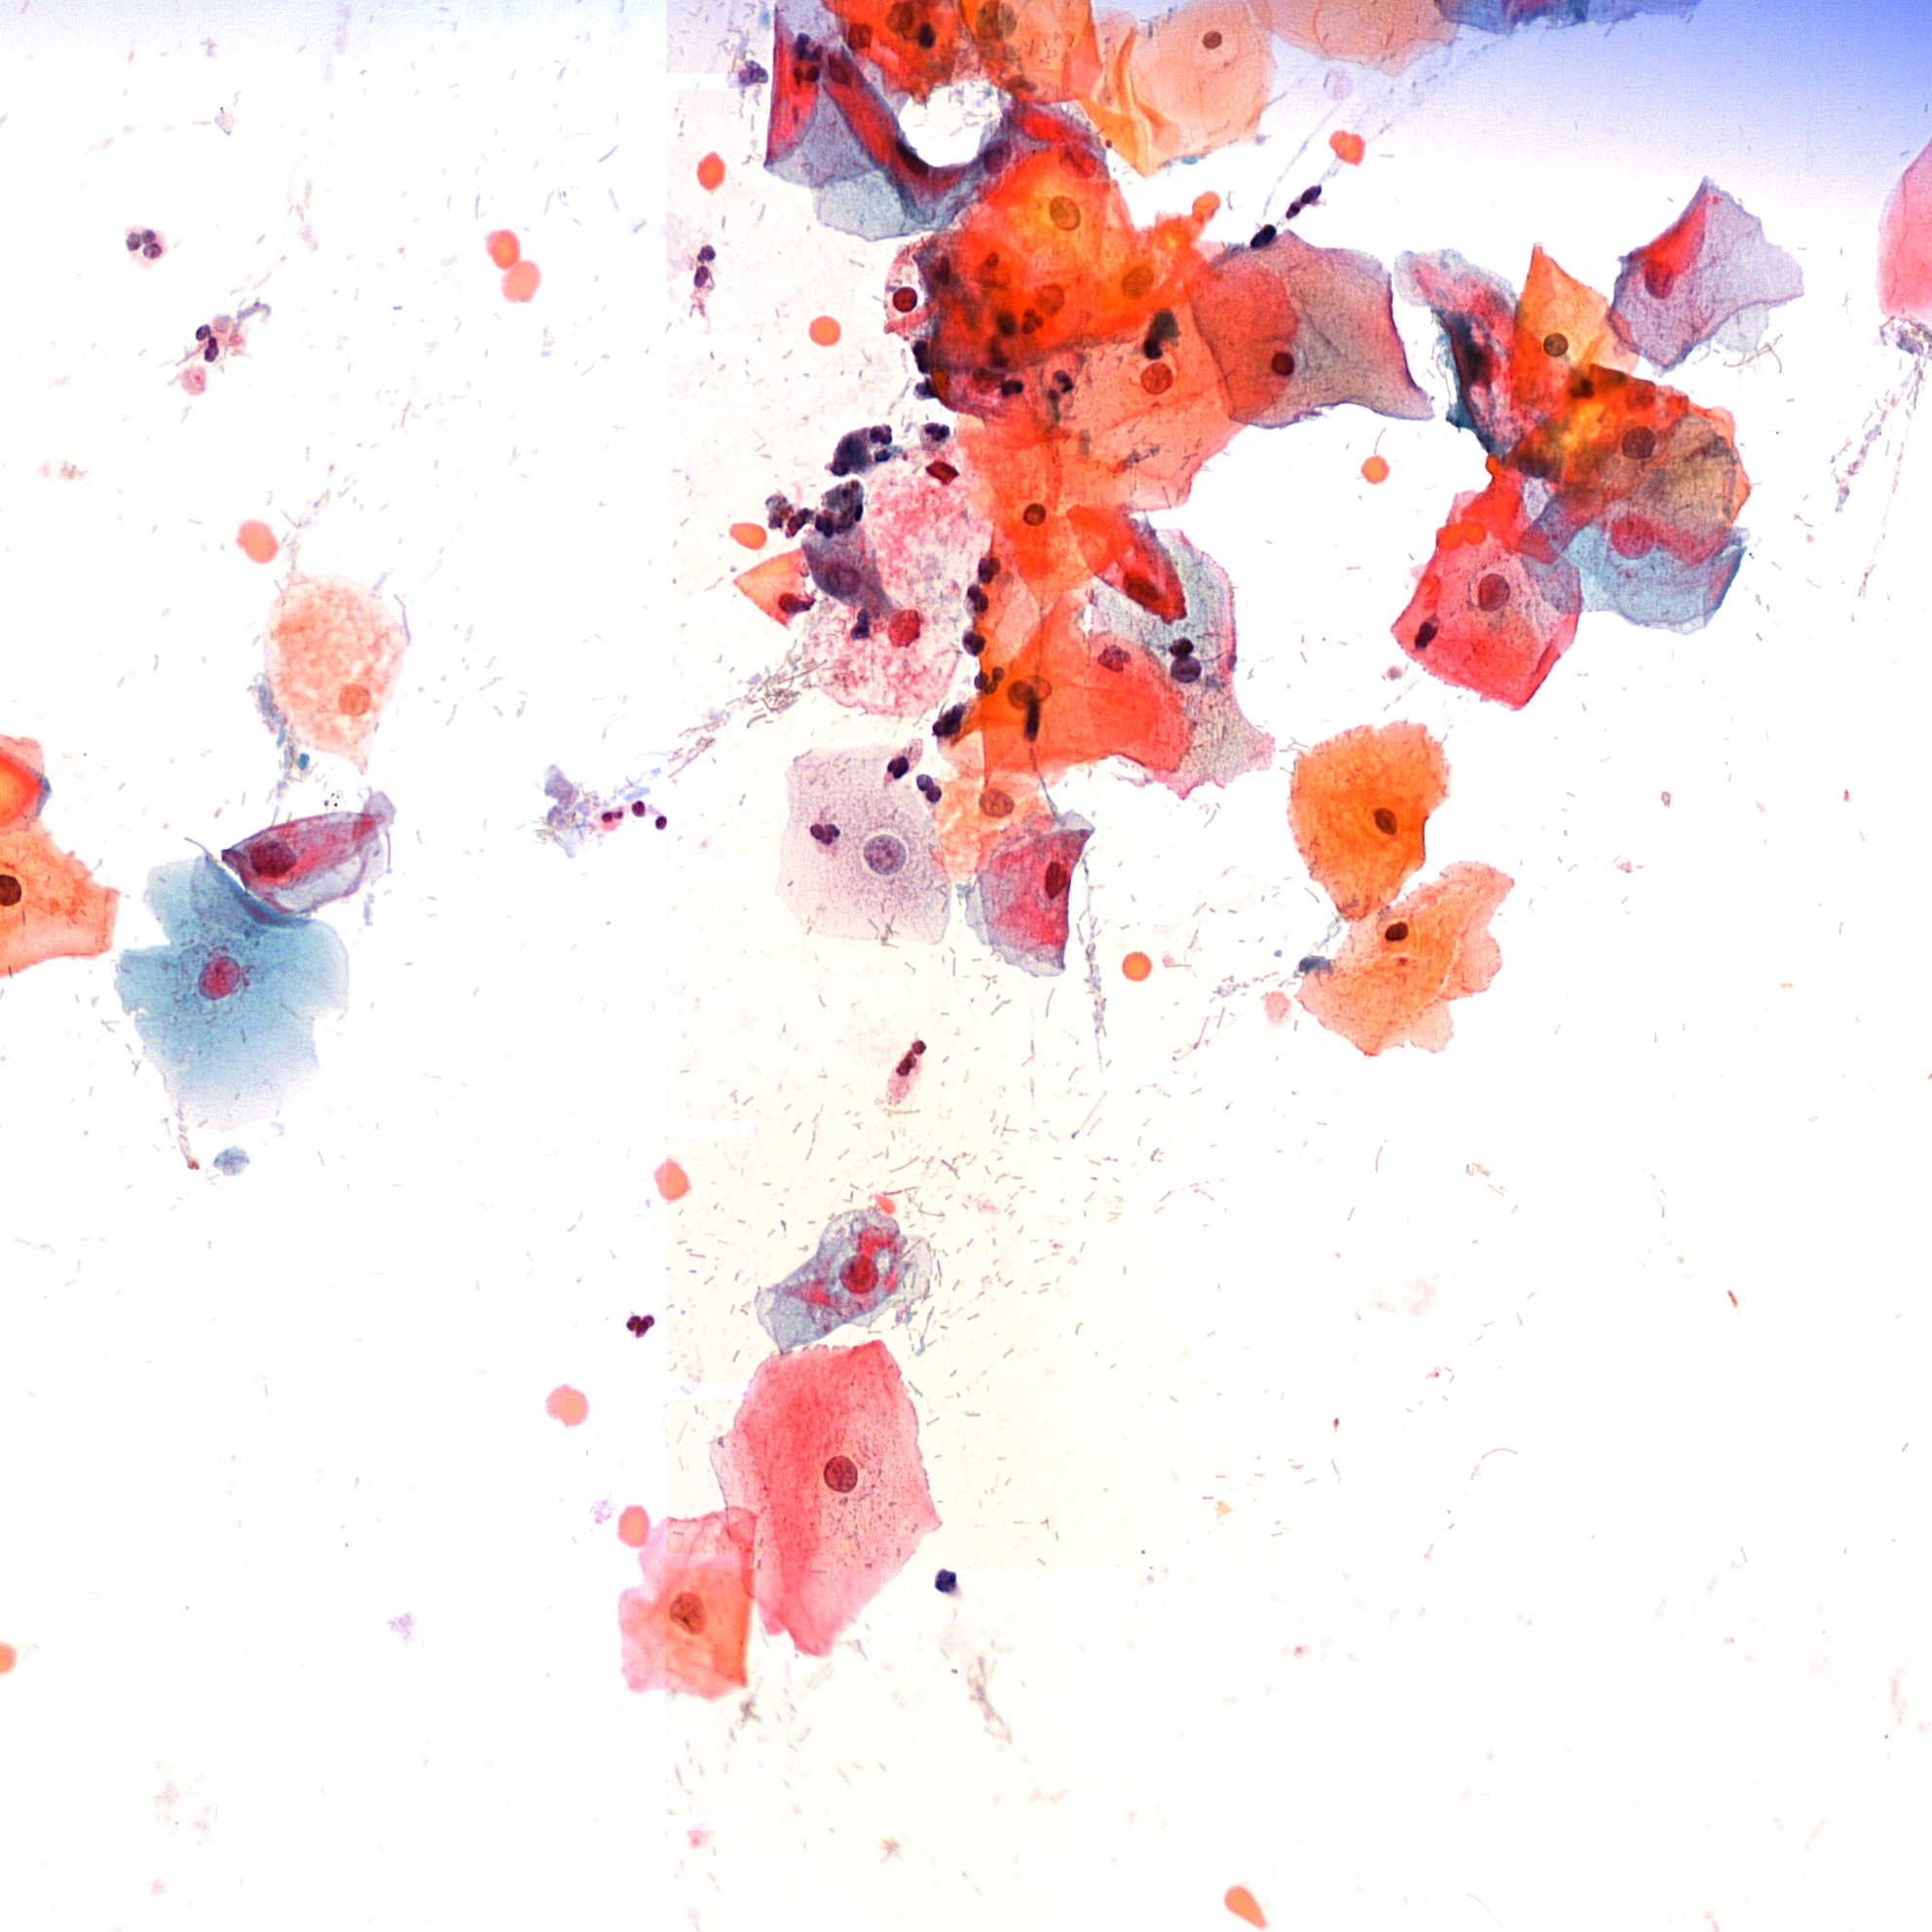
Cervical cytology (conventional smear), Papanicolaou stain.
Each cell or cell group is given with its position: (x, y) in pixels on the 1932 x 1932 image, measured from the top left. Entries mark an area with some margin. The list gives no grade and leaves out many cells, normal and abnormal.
Normal cells (NILM) at (1622, 529)
Normal cells (NILM) at (856, 1503)